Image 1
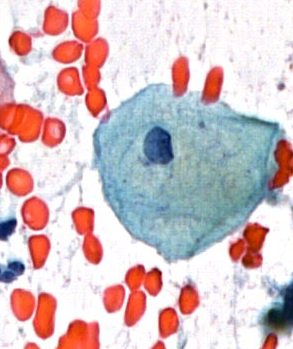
Papanicolaou-stained cervical smear.
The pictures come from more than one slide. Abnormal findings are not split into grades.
Seen here: normal, NILM.
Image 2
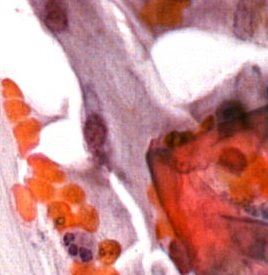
Classified as normal, NILM.
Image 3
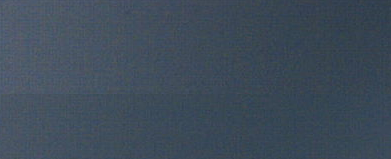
Read as unsuitable for assessment.
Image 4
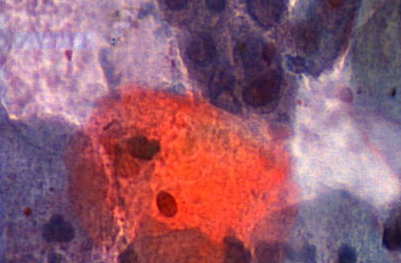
Classified as normal, NILM.
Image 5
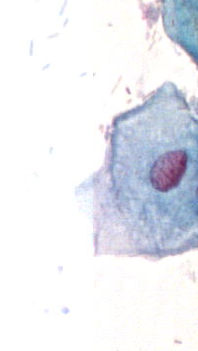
Interpretation: unsuitable for assessment.
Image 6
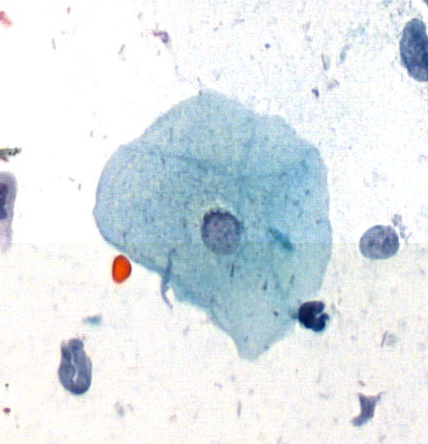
Interpretation: normal, NILM.
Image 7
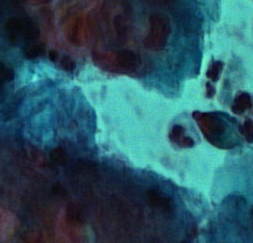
Interpretation: unsuitable for assessment.
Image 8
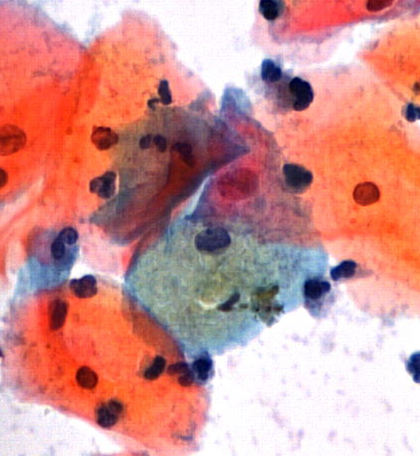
Seen here: normal, NILM.